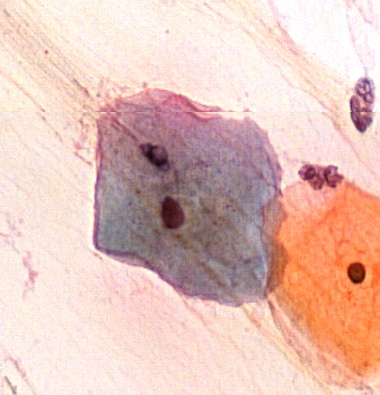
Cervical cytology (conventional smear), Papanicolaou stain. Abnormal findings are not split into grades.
Screening result: normal, NILM